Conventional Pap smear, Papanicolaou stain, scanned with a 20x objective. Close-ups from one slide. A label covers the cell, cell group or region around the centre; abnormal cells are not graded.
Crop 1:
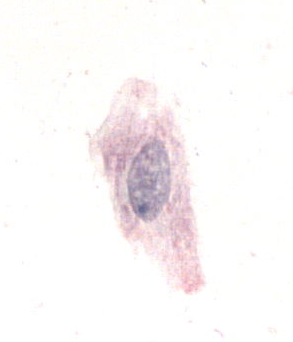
Screening result: epithelial cell abnormality
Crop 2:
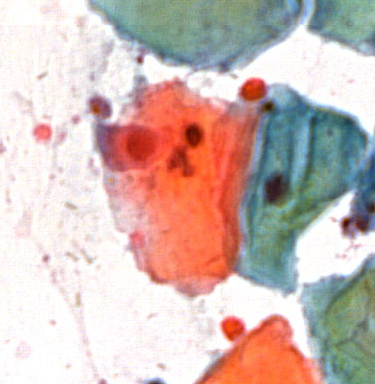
Screening result: no epithelial abnormality (NILM)
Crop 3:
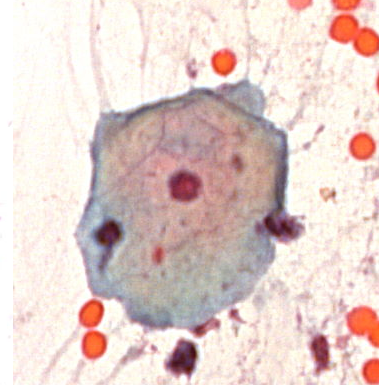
Screening result: no epithelial abnormality (NILM)
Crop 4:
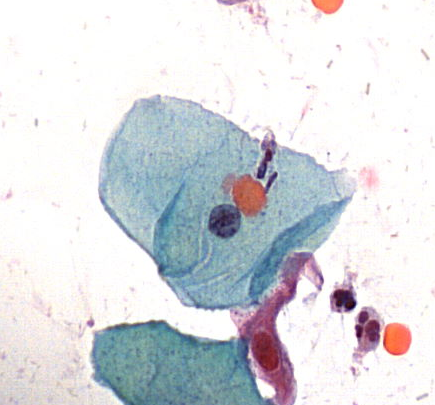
Screening result: no epithelial abnormality (NILM)
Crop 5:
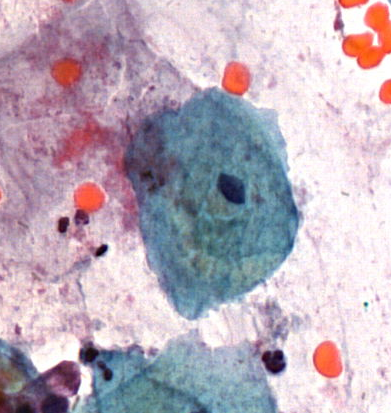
Screening result: no epithelial abnormality (NILM)
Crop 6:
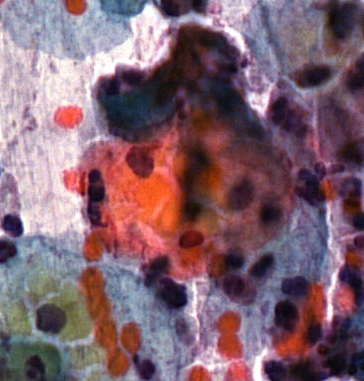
Screening result: no epithelial abnormality (NILM)
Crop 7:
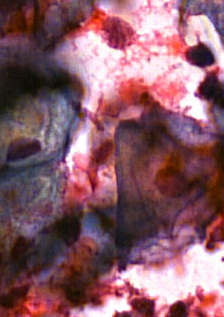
Screening result: no epithelial abnormality (NILM)
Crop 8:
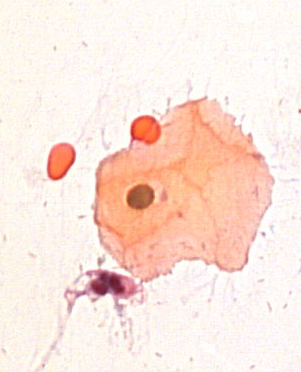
Screening result: no epithelial abnormality (NILM)